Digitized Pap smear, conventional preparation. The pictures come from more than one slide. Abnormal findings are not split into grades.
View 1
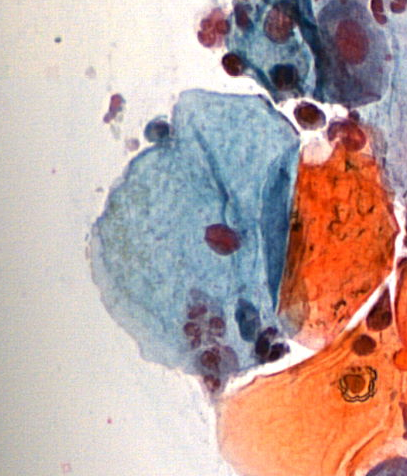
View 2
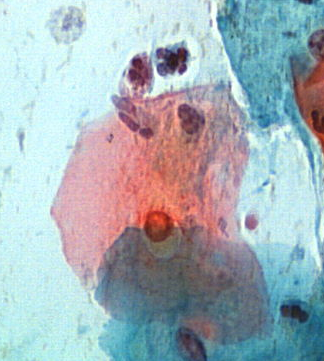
View 1: negative for intraepithelial lesion or malignancy (NILM)
View 2: negative for intraepithelial lesion or malignancy (NILM)